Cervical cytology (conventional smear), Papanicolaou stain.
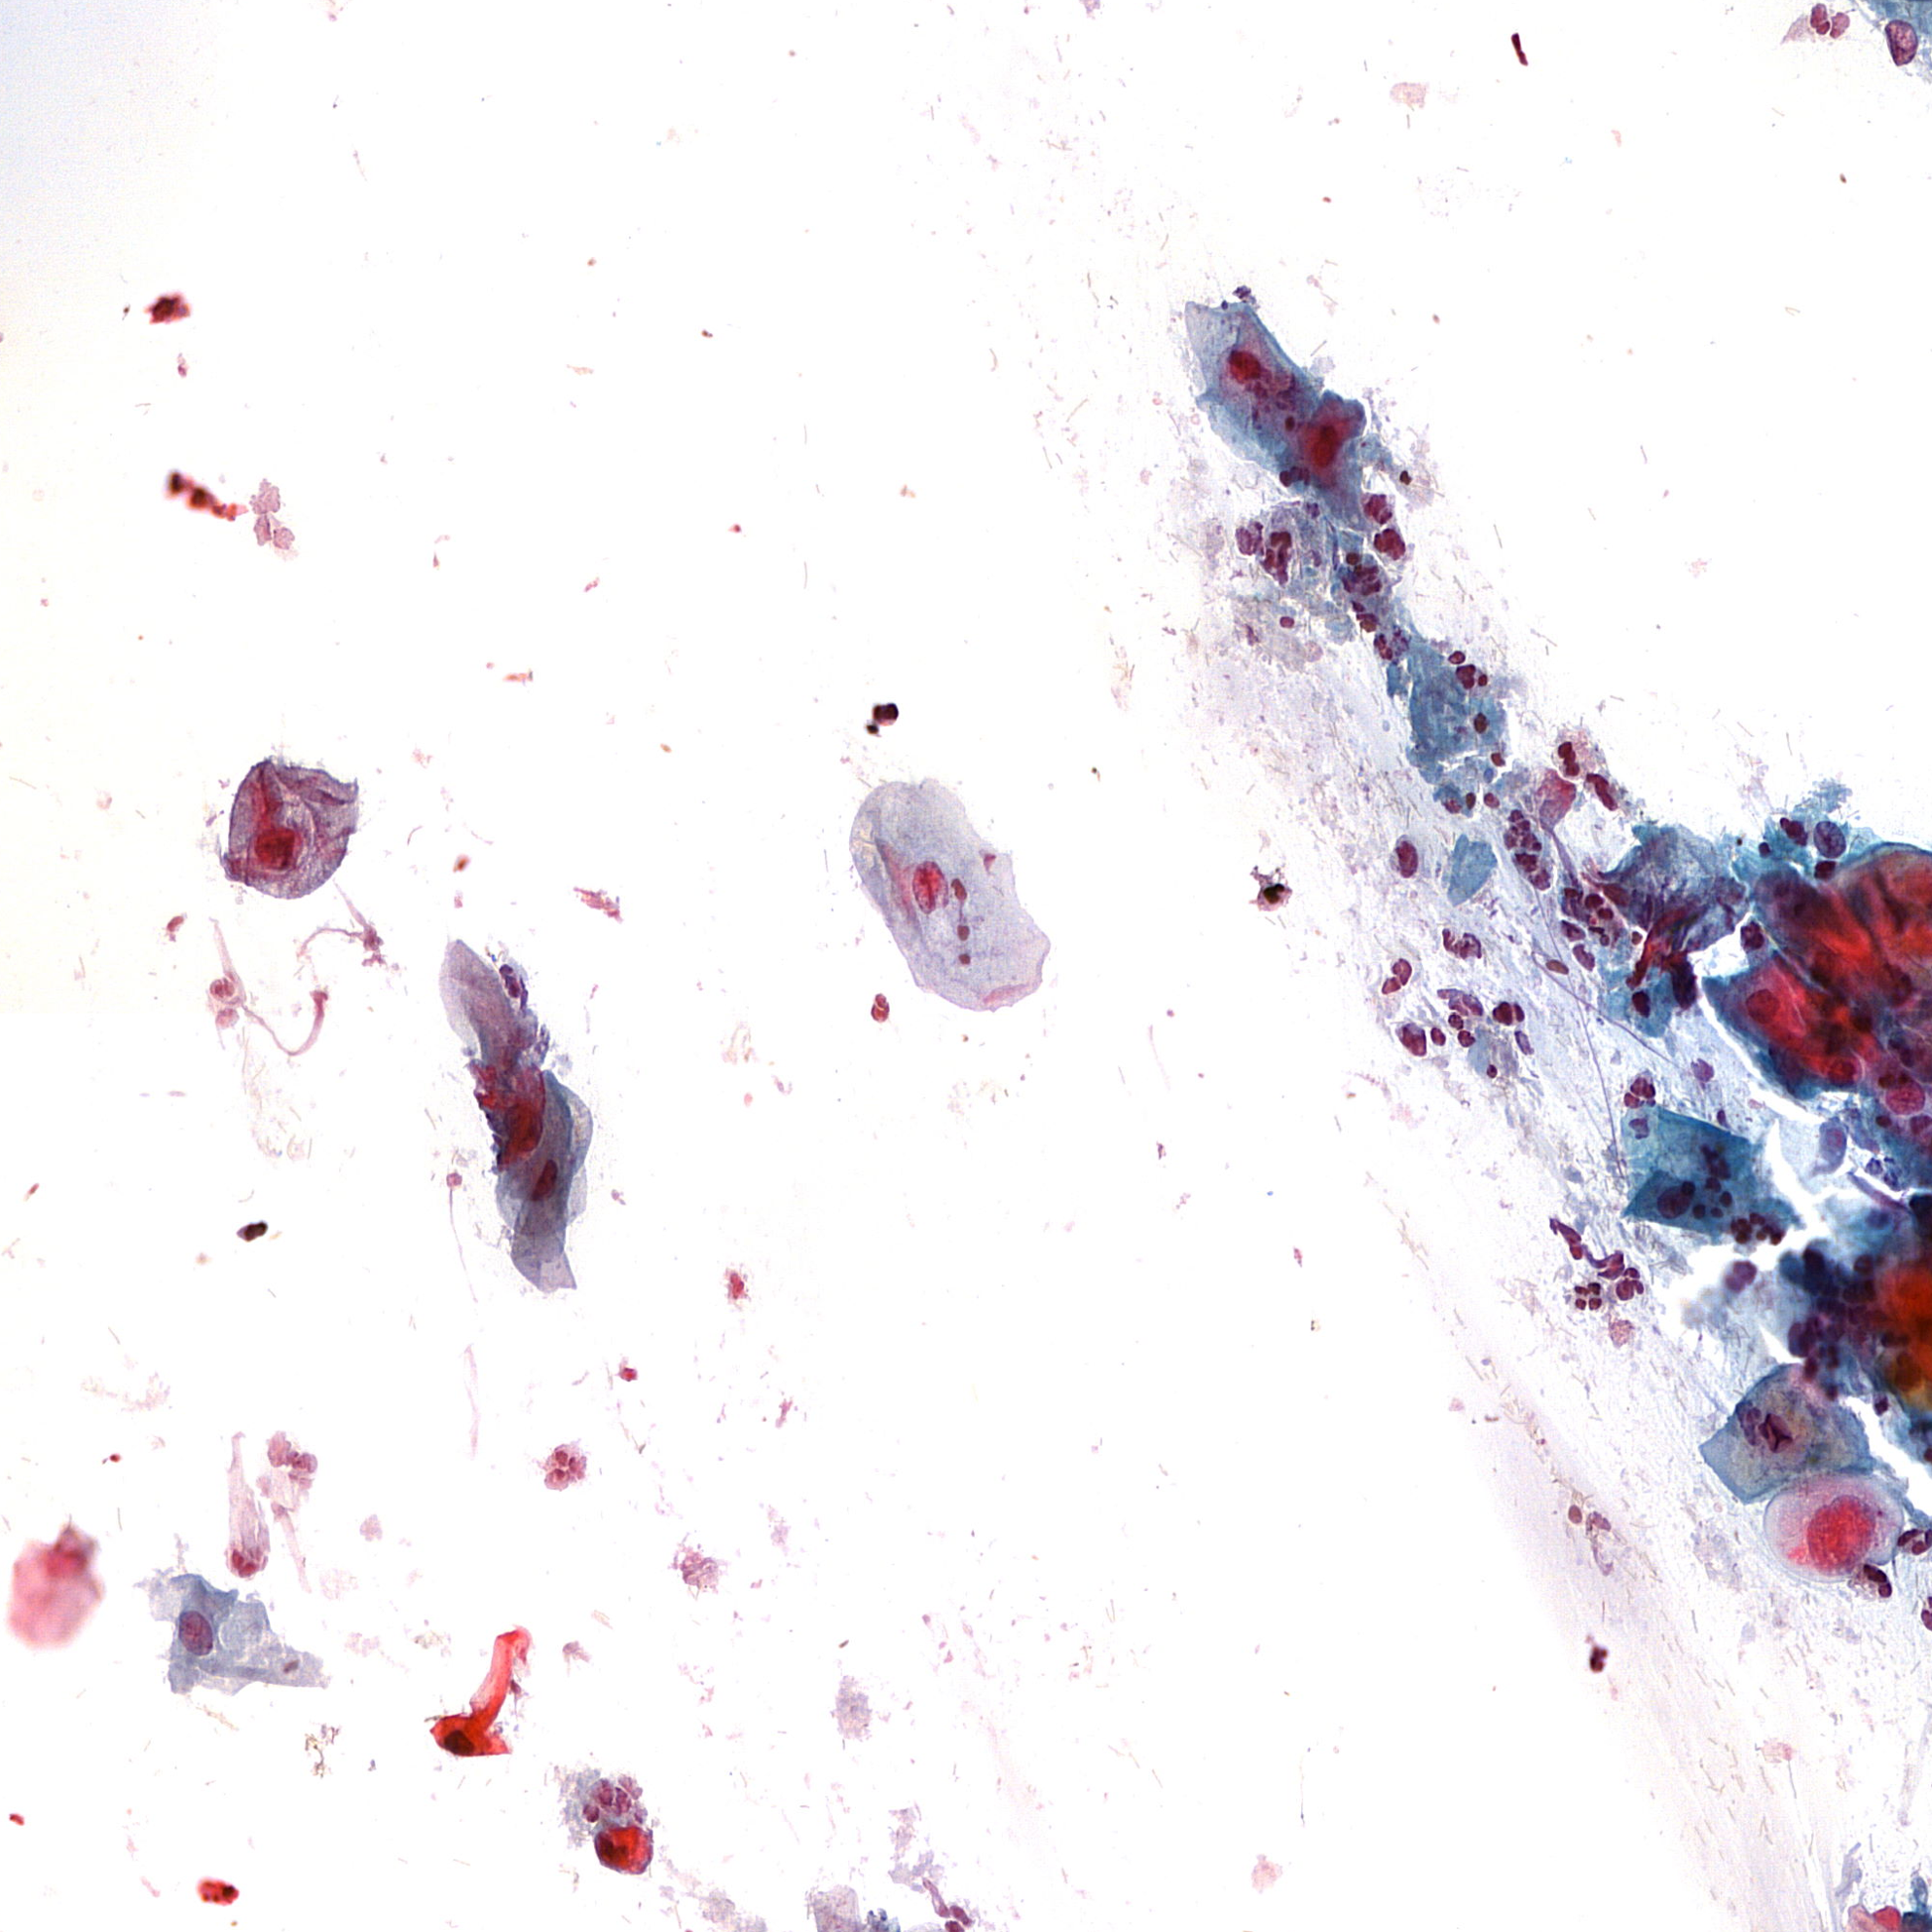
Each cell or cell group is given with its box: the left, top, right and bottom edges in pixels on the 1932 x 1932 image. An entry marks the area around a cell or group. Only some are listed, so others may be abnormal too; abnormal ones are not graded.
Abnormal epithelial cells at left=1617, top=1285, right=1931, bottom=1668